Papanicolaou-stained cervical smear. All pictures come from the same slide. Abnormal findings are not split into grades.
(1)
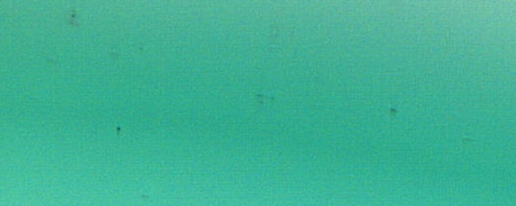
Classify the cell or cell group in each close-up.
Interpretation: not suitable for evaluation.
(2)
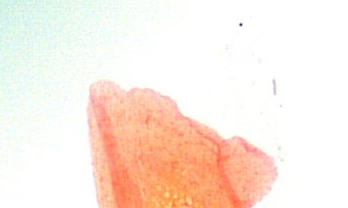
Interpretation: not suitable for evaluation.
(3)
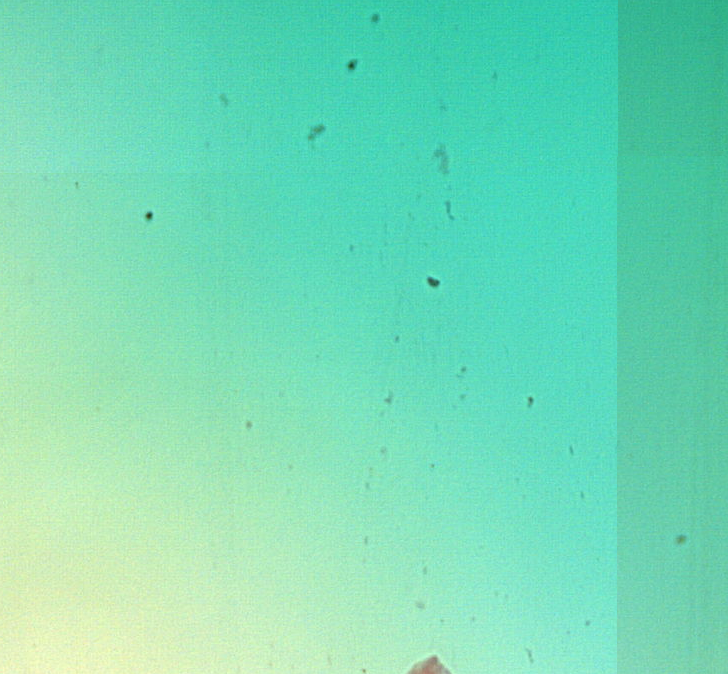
Seen here: not suitable for evaluation.